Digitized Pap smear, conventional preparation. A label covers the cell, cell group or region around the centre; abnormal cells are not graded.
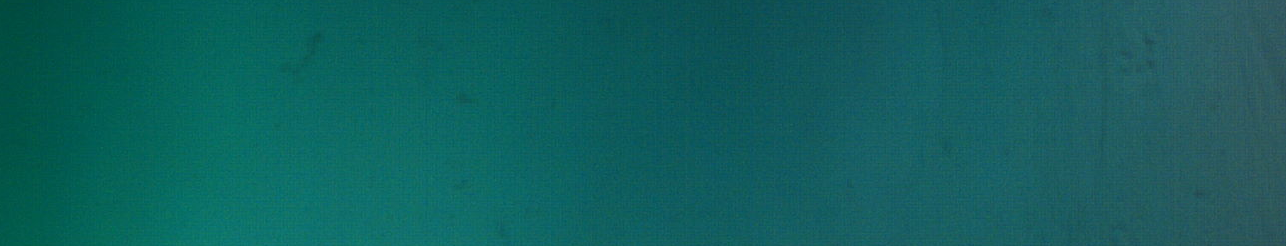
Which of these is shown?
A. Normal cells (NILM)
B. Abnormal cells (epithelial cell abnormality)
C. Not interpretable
C. Not interpretable